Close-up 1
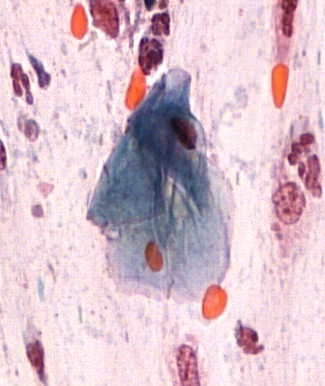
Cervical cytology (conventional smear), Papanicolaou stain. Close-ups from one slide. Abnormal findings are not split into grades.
{"screening_result": "normal cells (NILM)"}
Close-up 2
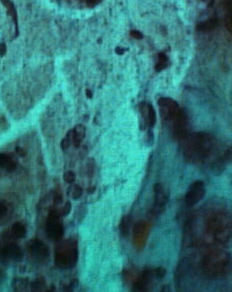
{"screening_result": "not interpretable"}